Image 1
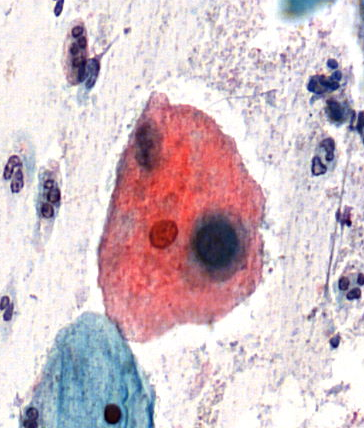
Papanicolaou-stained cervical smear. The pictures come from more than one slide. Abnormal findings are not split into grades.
Normal cells (NILM).
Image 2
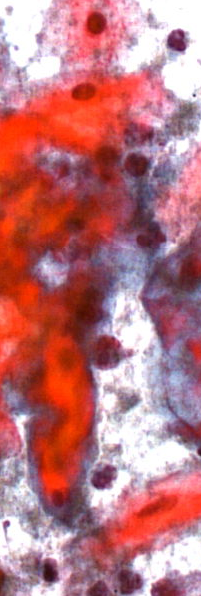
Classified as not interpretable.
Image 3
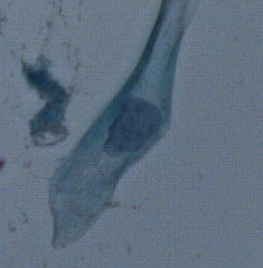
Read as abnormal epithelial cells.
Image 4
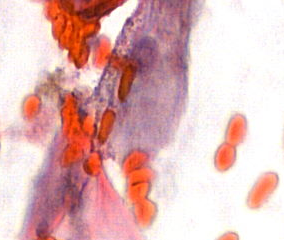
Interpretation: not interpretable.
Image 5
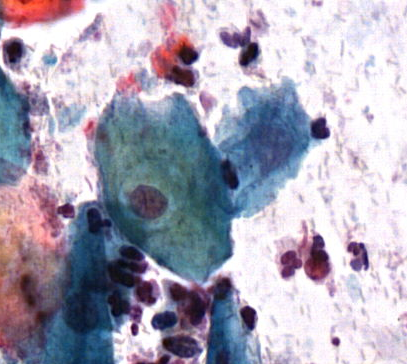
Read as abnormal epithelial cells.
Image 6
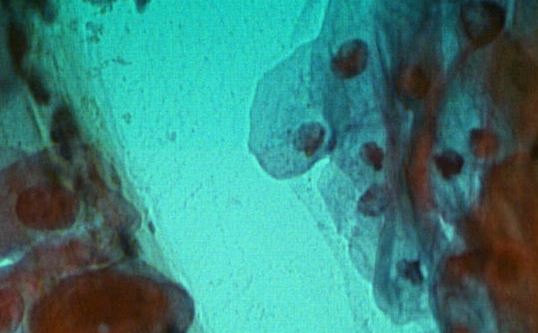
Seen here: abnormal epithelial cells.